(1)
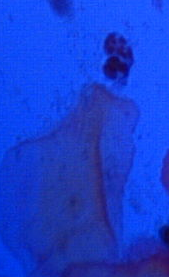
Papanicolaou-stained cervical smear.
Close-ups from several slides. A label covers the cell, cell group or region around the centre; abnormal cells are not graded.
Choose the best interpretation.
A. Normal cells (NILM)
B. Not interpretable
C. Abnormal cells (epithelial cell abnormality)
B. Not interpretable
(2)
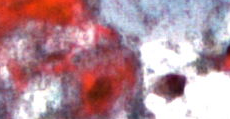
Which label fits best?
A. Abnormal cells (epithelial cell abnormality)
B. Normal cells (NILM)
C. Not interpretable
C. Not interpretable